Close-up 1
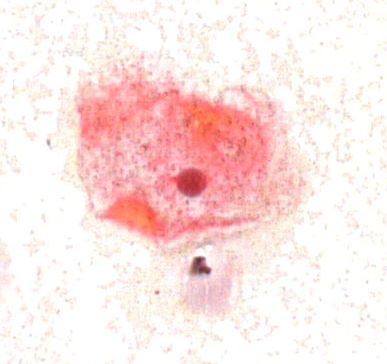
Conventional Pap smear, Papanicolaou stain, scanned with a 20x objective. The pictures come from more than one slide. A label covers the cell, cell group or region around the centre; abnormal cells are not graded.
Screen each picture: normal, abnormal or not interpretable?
Normal, NILM.
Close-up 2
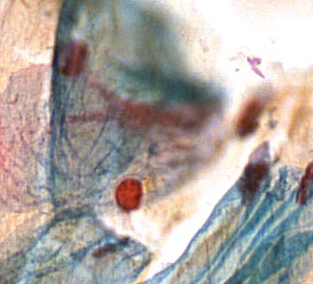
Interpretation: normal, NILM.
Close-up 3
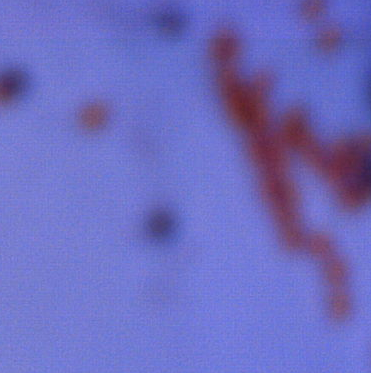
Unsuitable for assessment.
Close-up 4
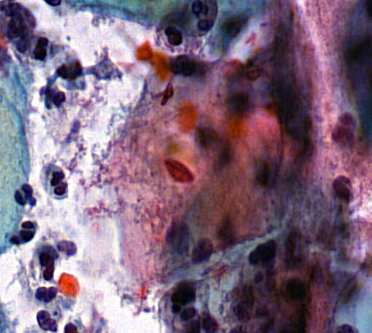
Seen here: unsuitable for assessment.
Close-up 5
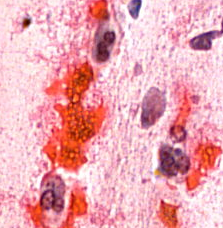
Read as unsuitable for assessment.
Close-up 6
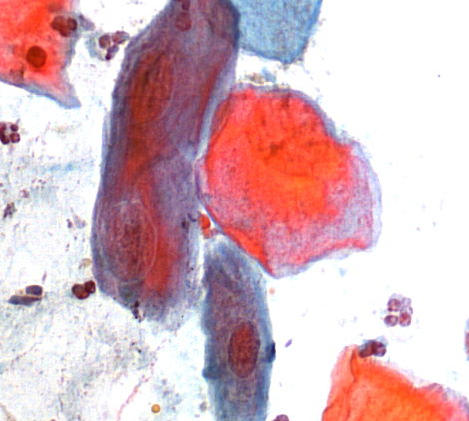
Read as epithelial cell abnormality.